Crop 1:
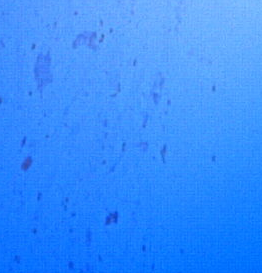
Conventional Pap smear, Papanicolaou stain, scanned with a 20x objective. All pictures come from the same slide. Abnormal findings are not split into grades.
Screening result: unsuitable for assessment
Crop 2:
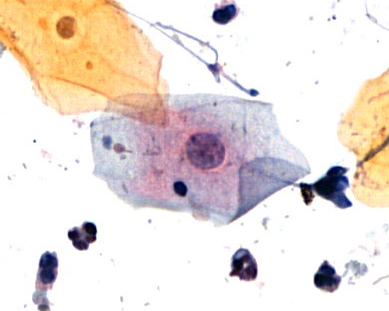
Screening result: negative for intraepithelial lesion or malignancy (NILM)
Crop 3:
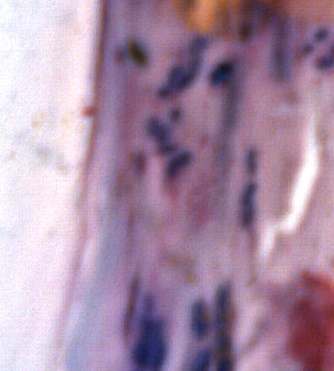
Screening result: unsuitable for assessment
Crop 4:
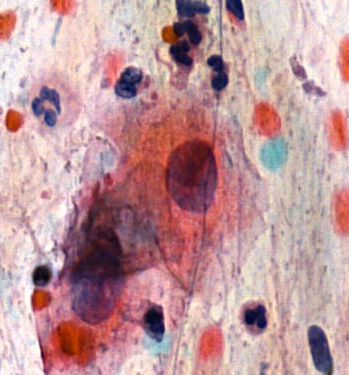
Screening result: abnormal epithelial cells
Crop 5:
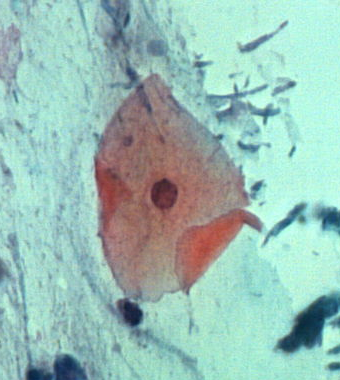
Screening result: negative for intraepithelial lesion or malignancy (NILM)